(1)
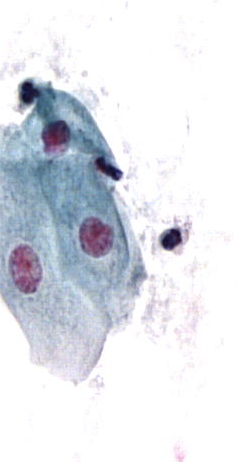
Conventional Pap smear, Papanicolaou stain, scanned with a 20x objective.
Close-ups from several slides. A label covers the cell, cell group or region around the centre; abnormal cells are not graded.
Screening result: abnormal epithelial cells
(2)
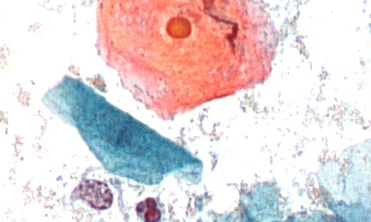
Screening result: not interpretable
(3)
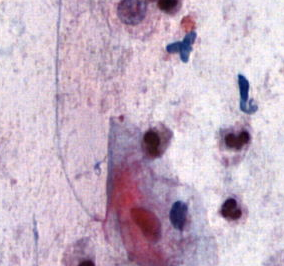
Screening result: not interpretable